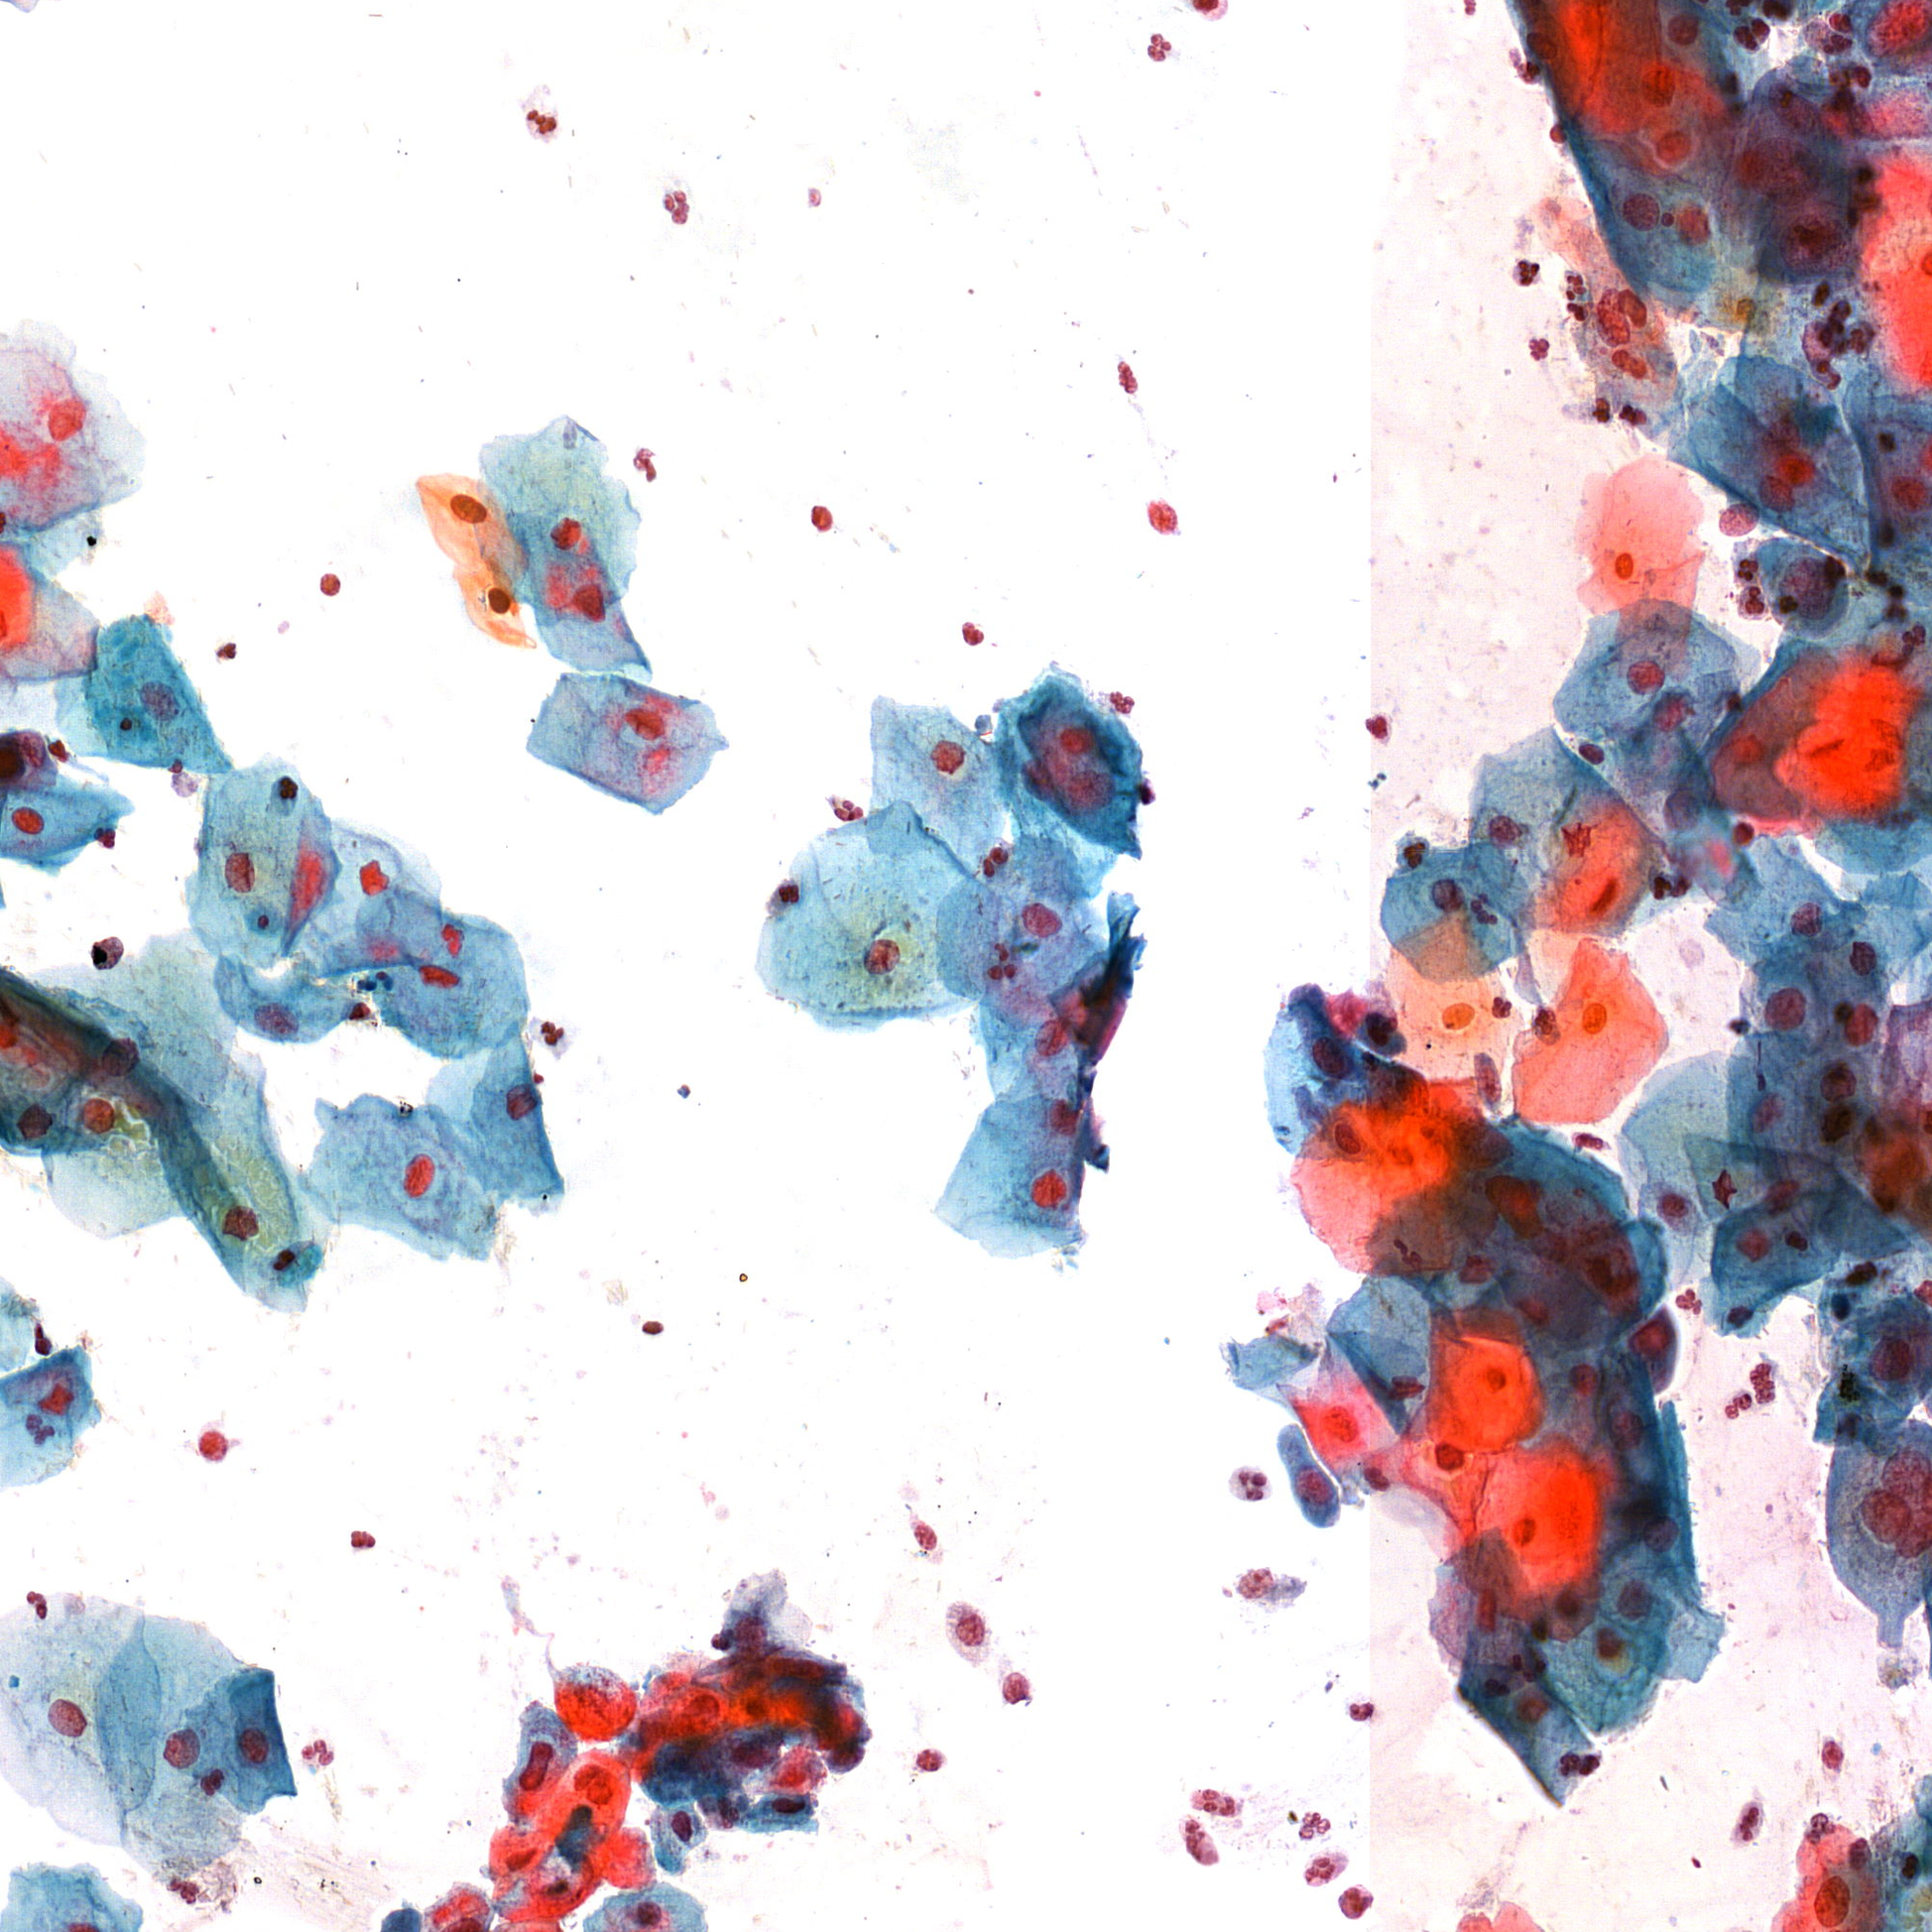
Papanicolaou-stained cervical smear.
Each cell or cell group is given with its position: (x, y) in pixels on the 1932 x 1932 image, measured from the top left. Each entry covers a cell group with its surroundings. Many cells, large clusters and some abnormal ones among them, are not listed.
Abnormal epithelial cells: (1859, 1876)
No epithelial abnormality (NILM): (1615, 58); (1649, 520); (532, 542); (621, 742); (56, 820); (1787, 929); (1379, 1133); (1879, 1196); (1500, 1478); (185, 1727)